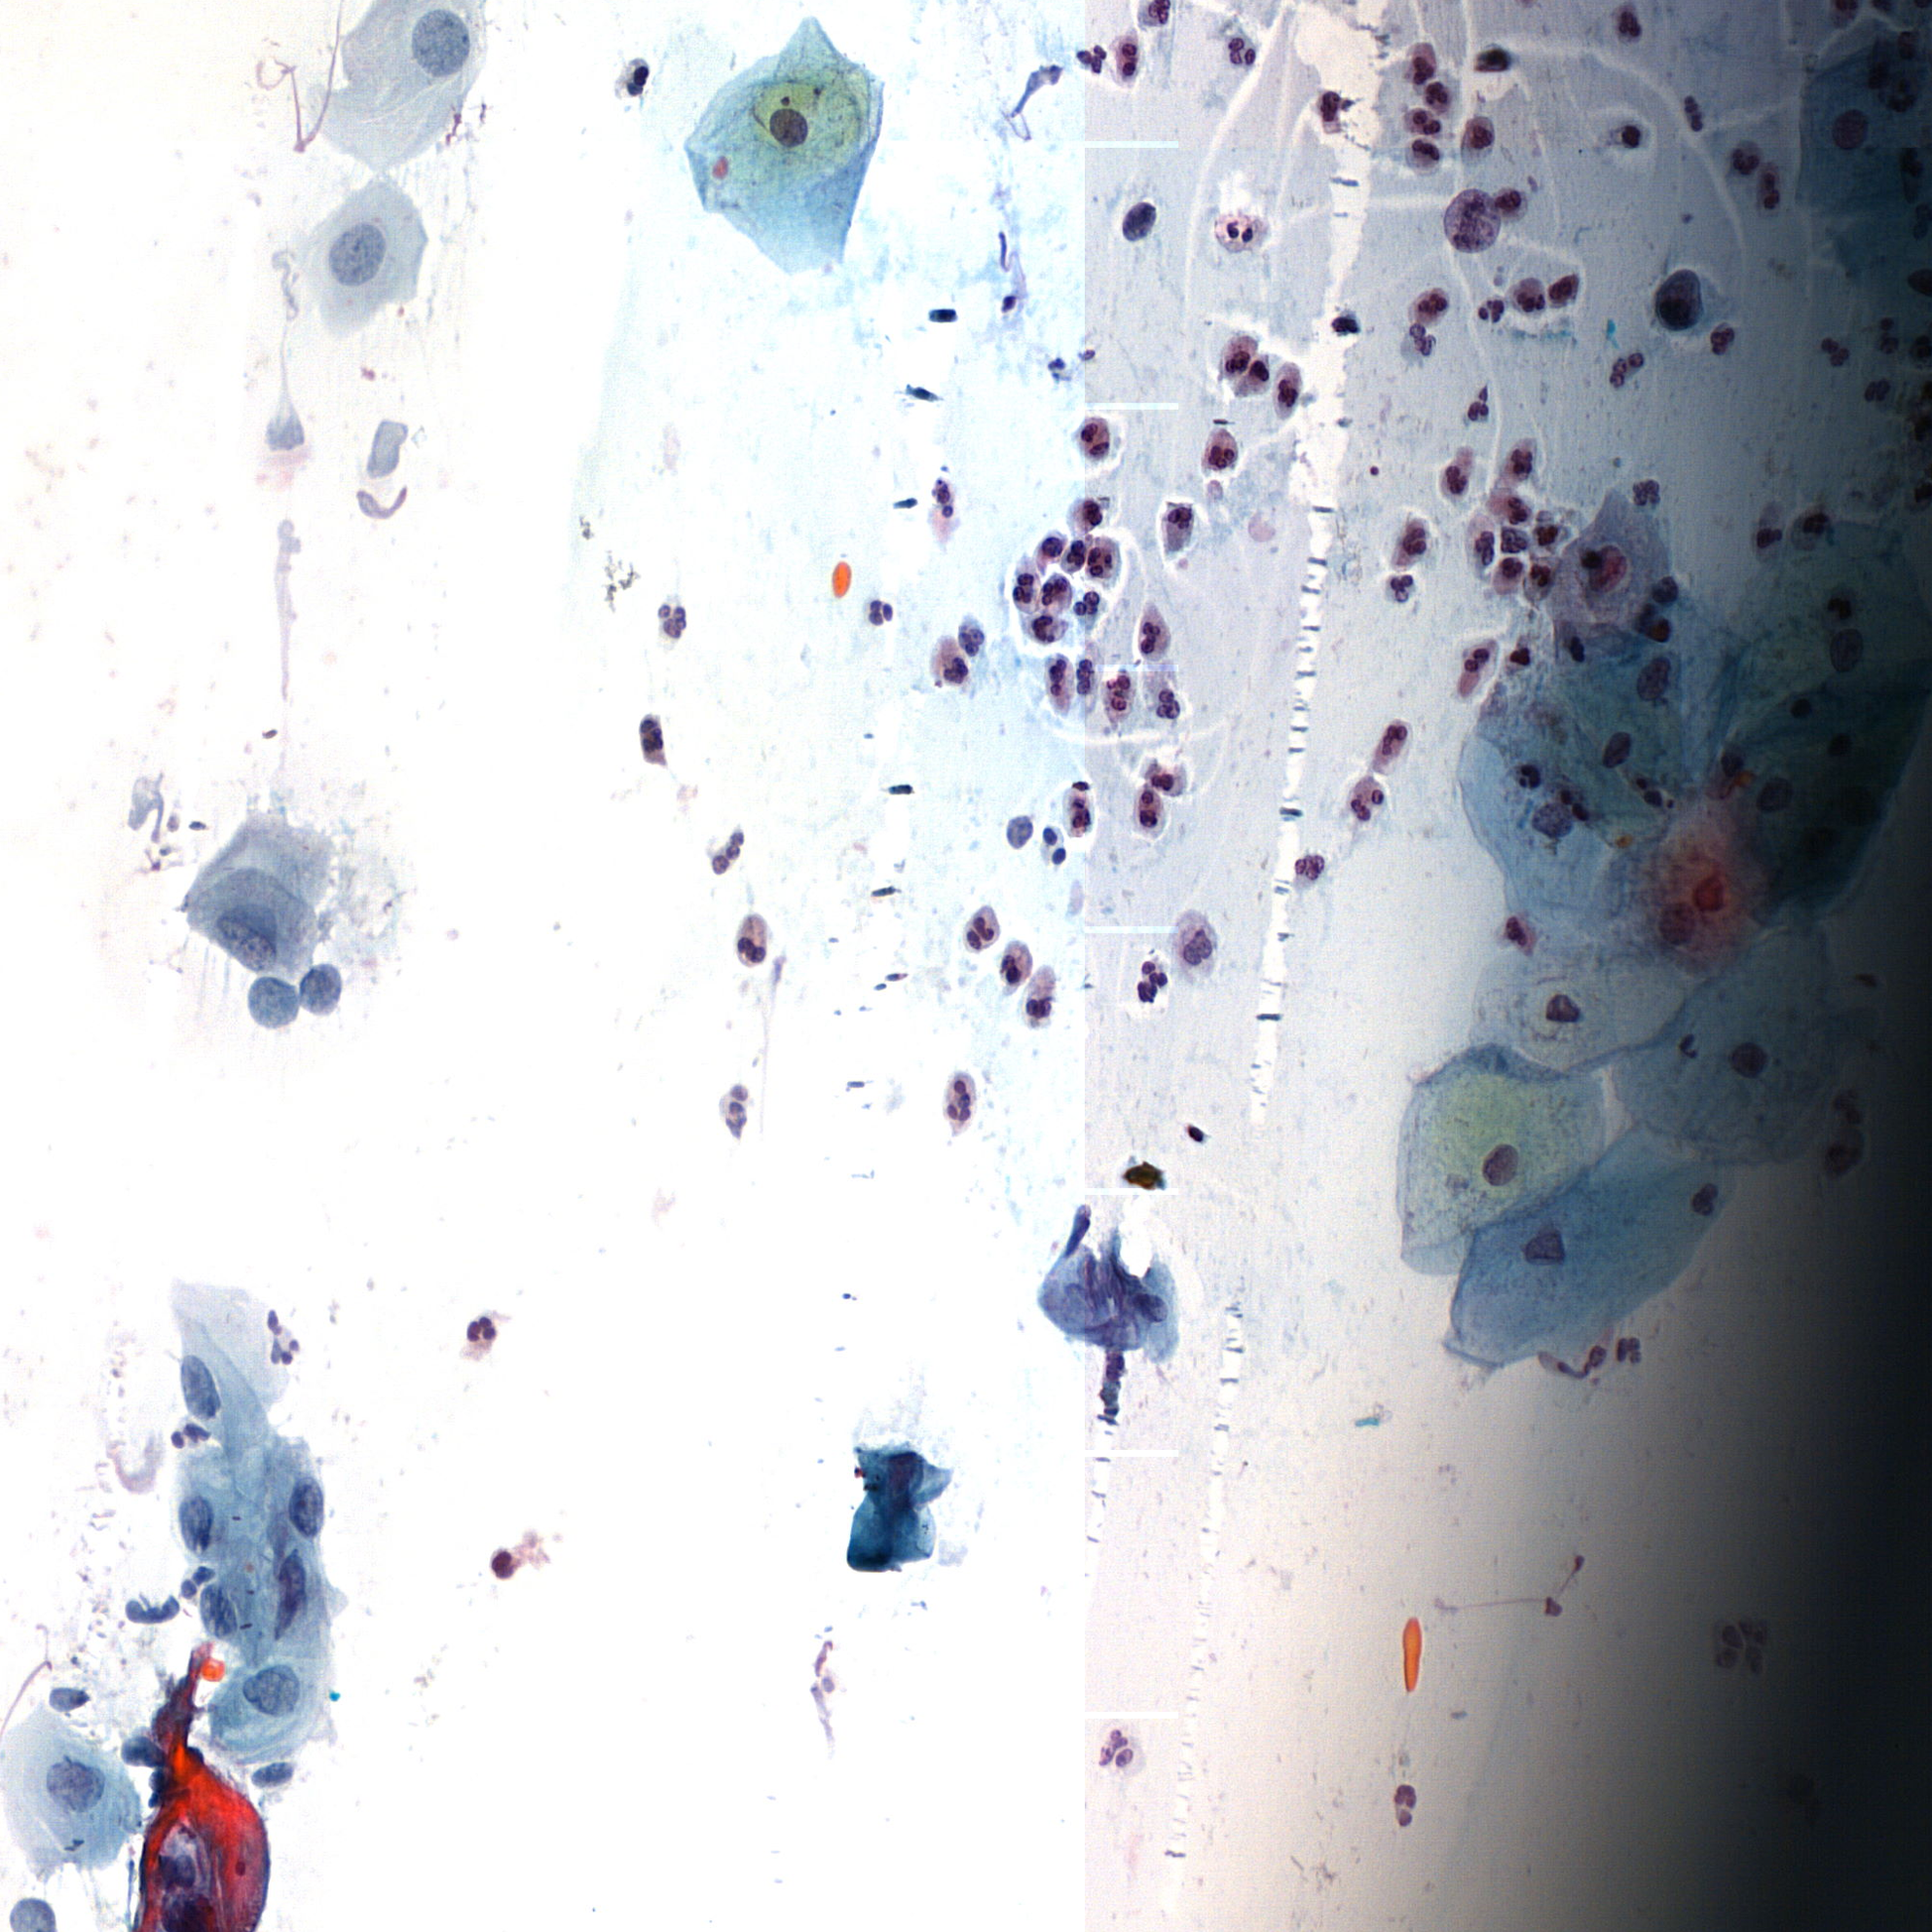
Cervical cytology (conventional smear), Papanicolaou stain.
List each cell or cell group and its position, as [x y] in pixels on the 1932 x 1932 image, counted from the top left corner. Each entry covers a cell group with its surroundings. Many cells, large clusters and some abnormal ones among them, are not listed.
Abnormal epithelial cells: [250 891]
Negative for intraepithelial lesion or malignancy (NILM): [449 27]; [783 176]; [1690 1072]; [1575 1258]